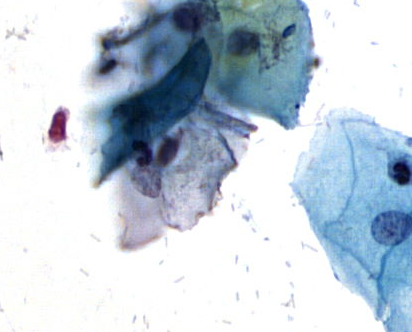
Papanicolaou-stained cervical smear.
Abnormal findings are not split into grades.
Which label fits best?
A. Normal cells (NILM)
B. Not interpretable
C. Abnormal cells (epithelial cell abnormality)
B. Not interpretable